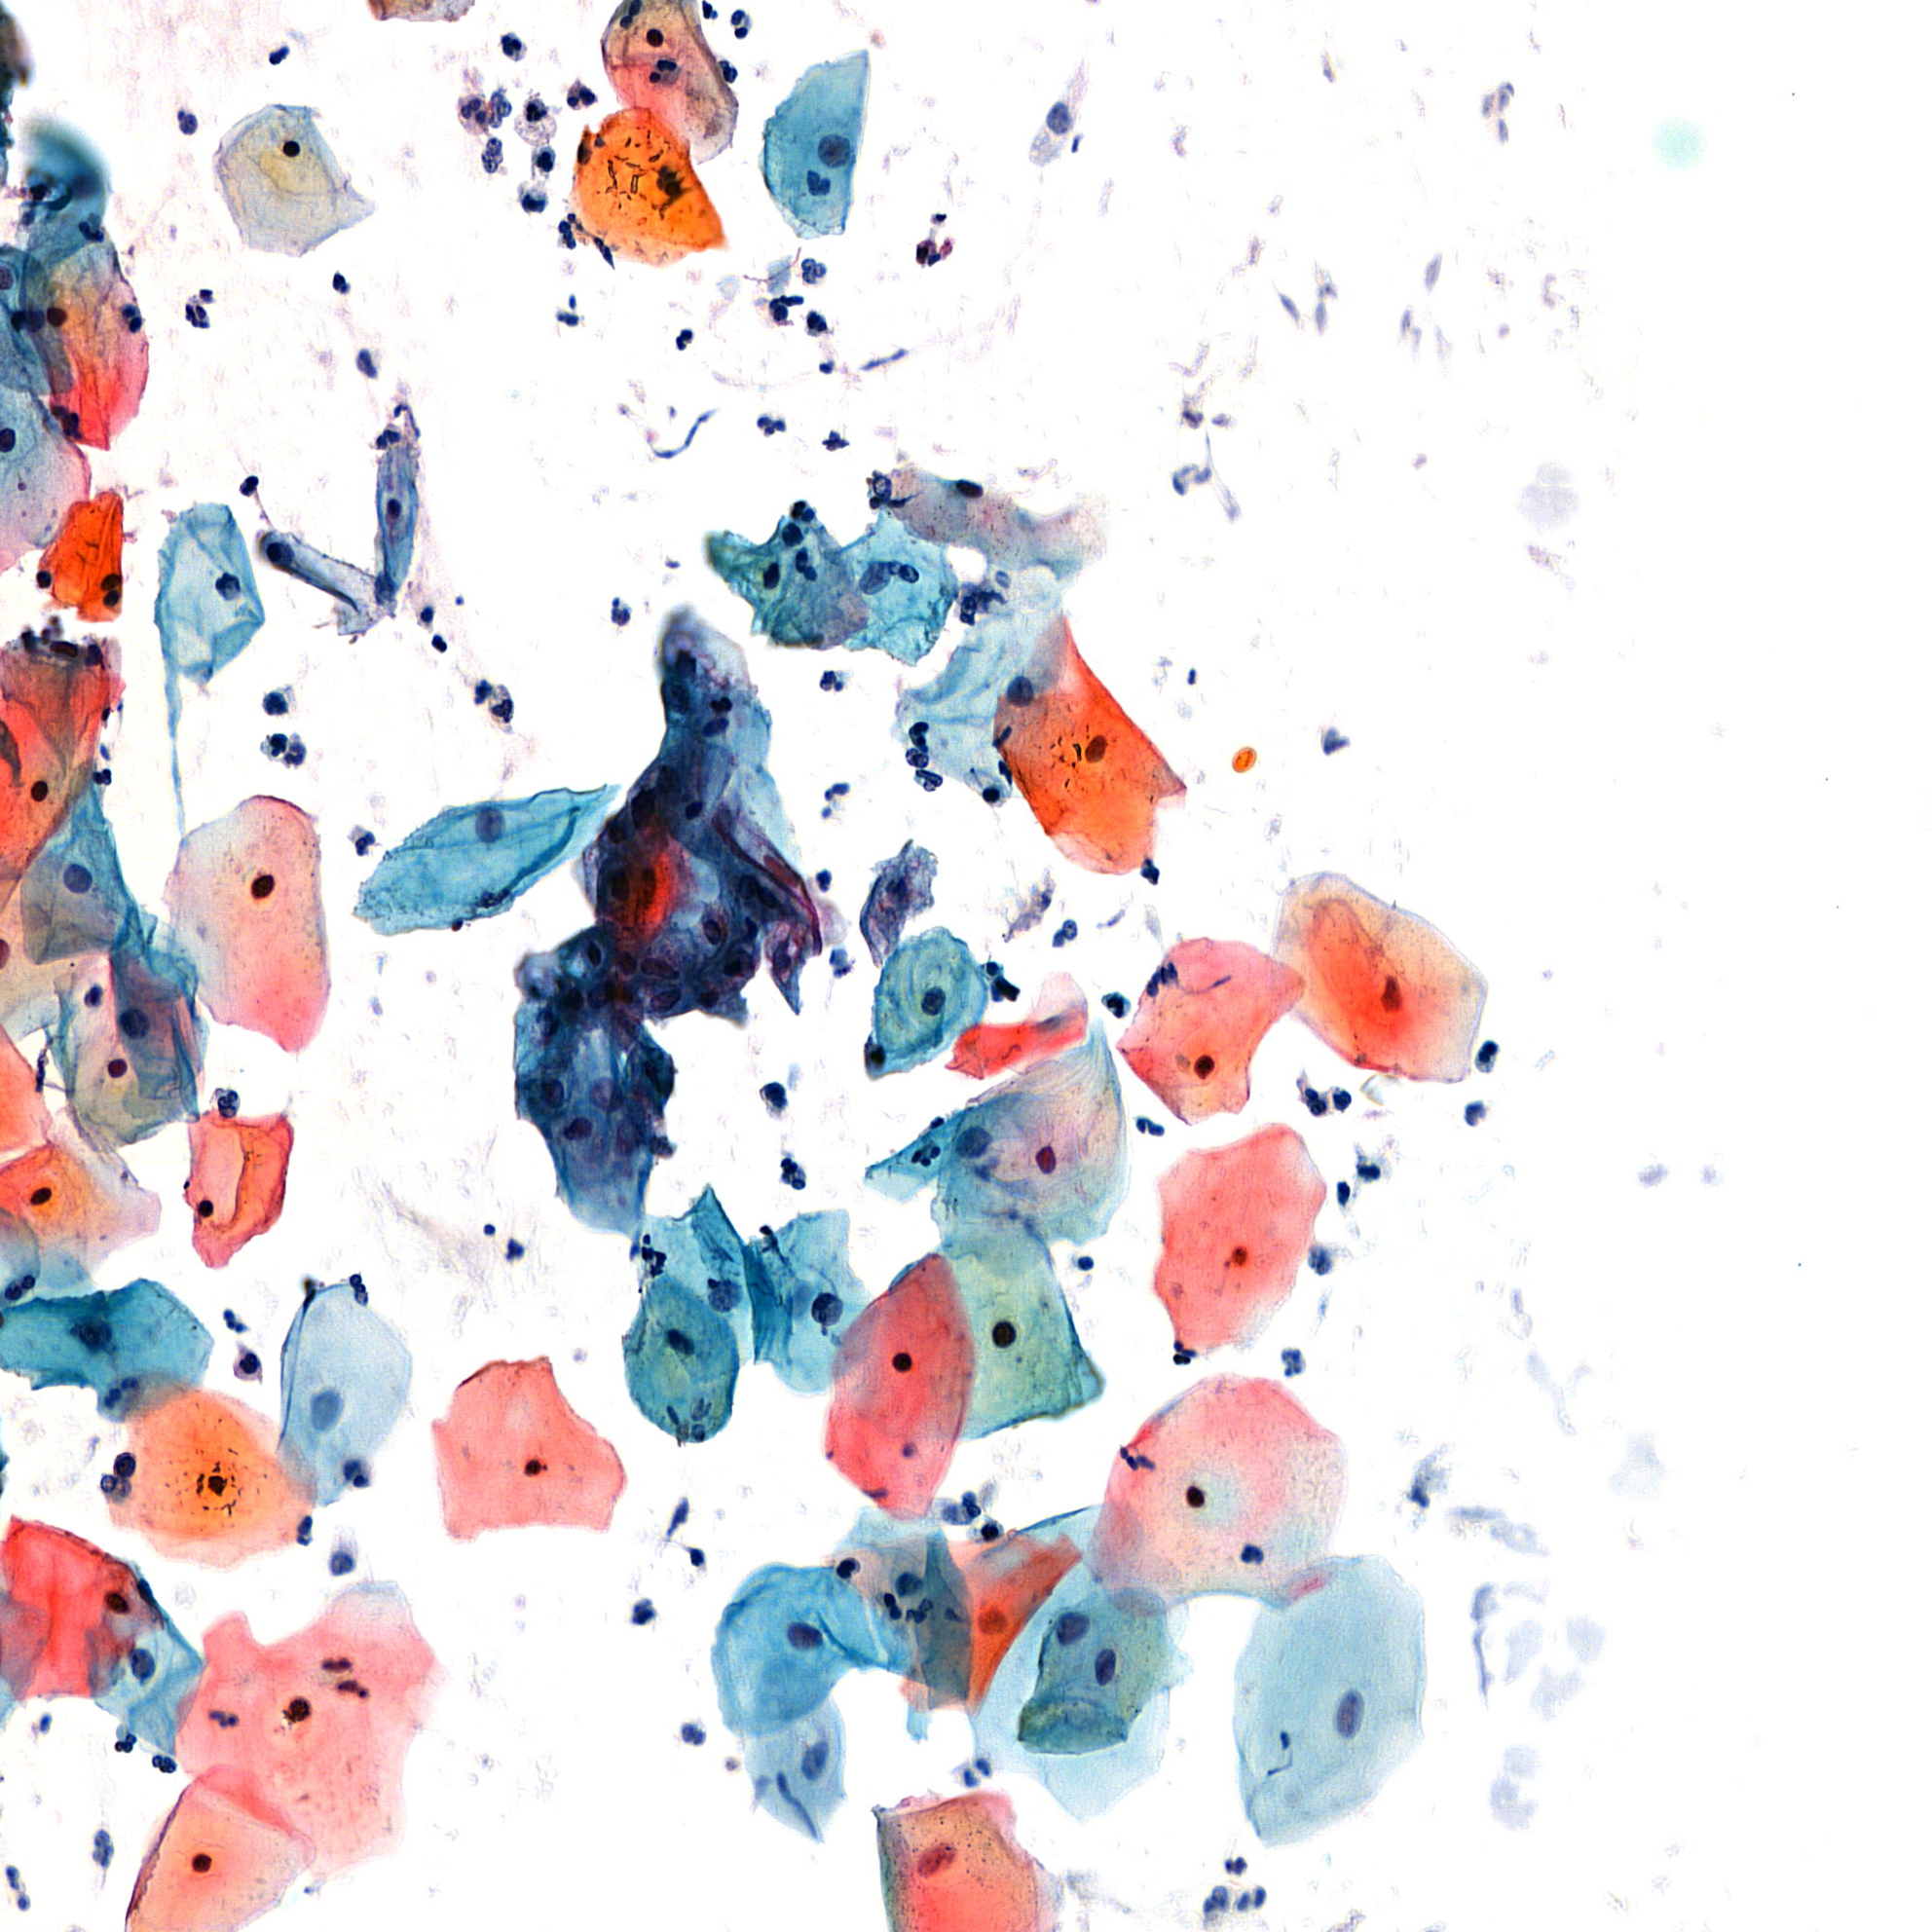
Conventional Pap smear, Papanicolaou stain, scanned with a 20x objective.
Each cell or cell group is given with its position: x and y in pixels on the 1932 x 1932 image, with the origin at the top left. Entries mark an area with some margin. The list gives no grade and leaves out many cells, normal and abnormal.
- x=666, y=65: normal, NILM
- x=818, y=159: normal, NILM
- x=288, y=180: normal, NILM
- x=73, y=352: normal, NILM
- x=207, y=589: normal, NILM
- x=994, y=696: normal, NILM
- x=932, y=1005: normal, NILM
- x=595, y=1086: epithelial cell abnormality
- x=1269, y=1239: normal, NILM
- x=342, y=1394: normal, NILM
- x=539, y=1446: normal, NILM
- x=349, y=1682: normal, NILM
- x=1331, y=1696: normal, NILM
- x=962, y=1867: normal, NILM